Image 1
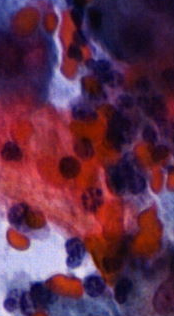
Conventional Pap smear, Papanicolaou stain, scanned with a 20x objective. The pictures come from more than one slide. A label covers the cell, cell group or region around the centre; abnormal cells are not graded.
Read as negative for intraepithelial lesion or malignancy (NILM).
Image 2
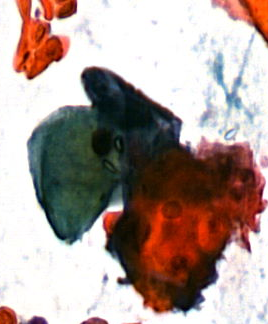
Classified as not suitable for evaluation.
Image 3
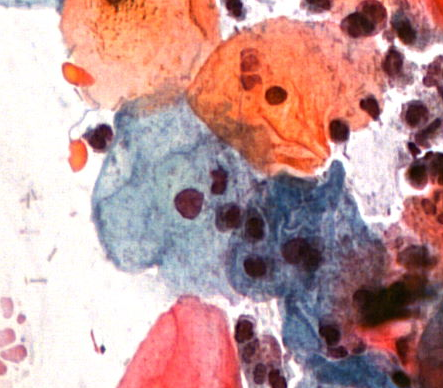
Seen here: negative for intraepithelial lesion or malignancy (NILM).
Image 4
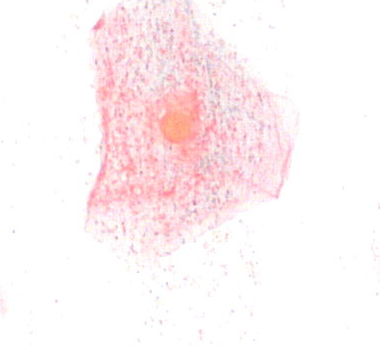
Classified as not suitable for evaluation.
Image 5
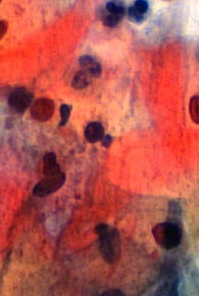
Read as not suitable for evaluation.
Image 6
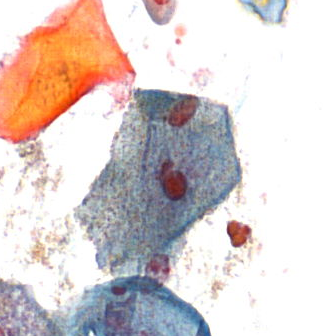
Interpretation: negative for intraepithelial lesion or malignancy (NILM).